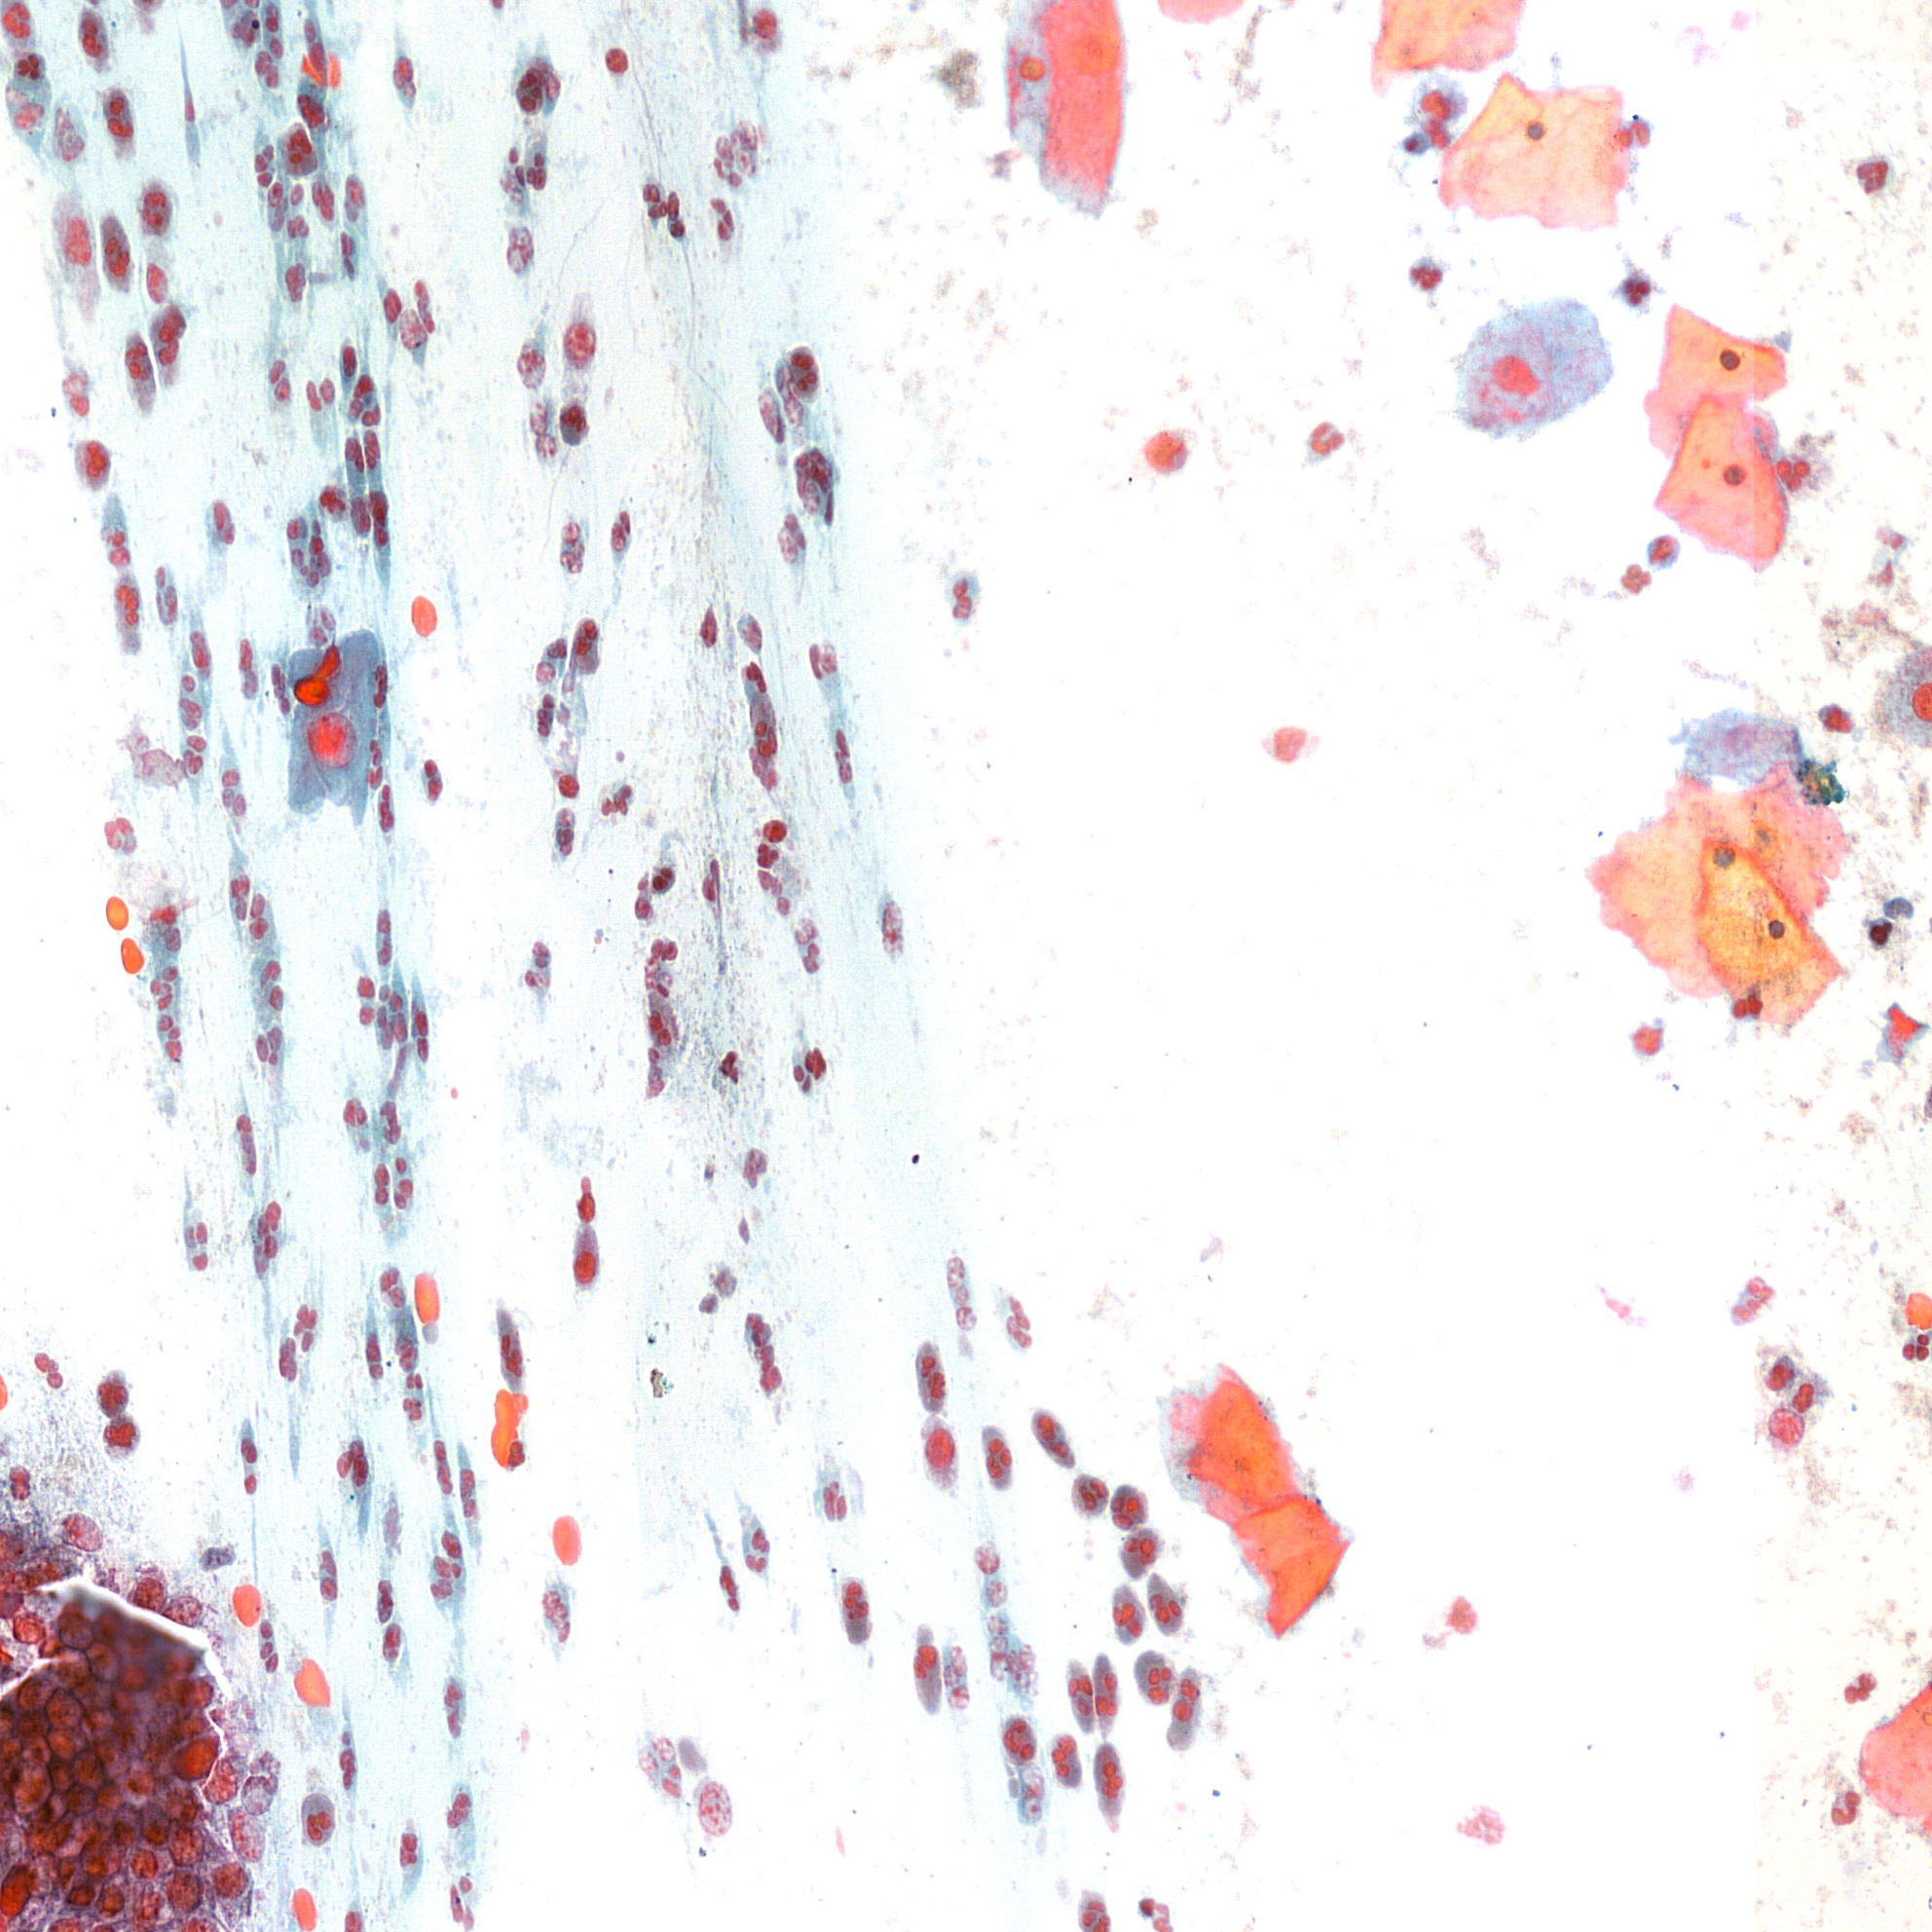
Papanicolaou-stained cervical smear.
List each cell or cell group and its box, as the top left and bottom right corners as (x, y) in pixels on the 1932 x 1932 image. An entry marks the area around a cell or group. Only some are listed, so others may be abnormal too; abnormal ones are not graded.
- (1376, 202), (1689, 520): not interpretable
- (1564, 232), (1887, 650): normal cells (NILM)
- (1506, 622), (1932, 1119): normal cells (NILM)
- (1077, 1289), (1442, 1718): abnormal epithelial cells
- (1776, 1597), (1932, 1932): not interpretable